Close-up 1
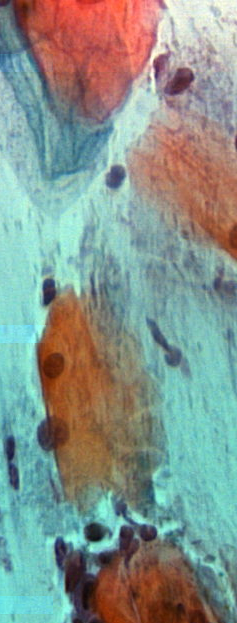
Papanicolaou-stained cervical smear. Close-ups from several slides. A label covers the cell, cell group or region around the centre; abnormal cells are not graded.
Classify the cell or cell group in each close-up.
Classified as not interpretable.
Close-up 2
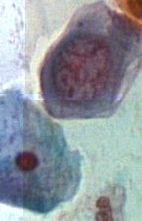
Read as abnormal cells (epithelial cell abnormality).
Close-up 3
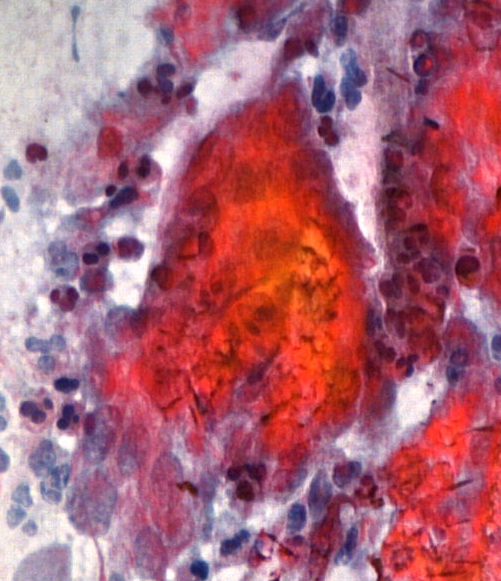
Abnormal cells (epithelial cell abnormality).
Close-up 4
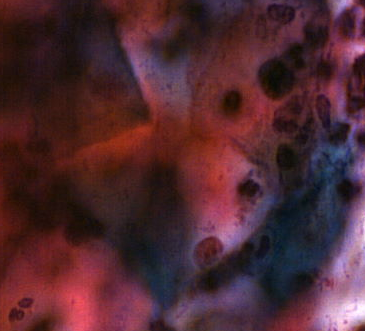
Not interpretable.
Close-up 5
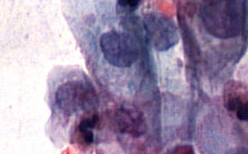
Interpretation: abnormal cells (epithelial cell abnormality).
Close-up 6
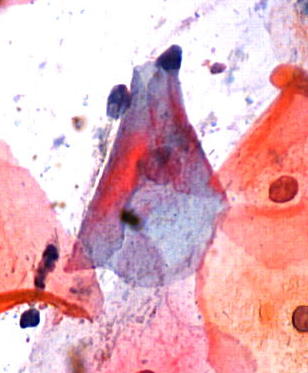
No epithelial abnormality (NILM).